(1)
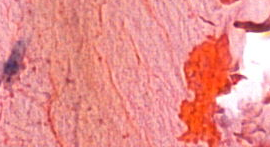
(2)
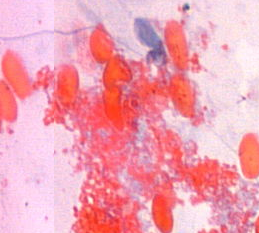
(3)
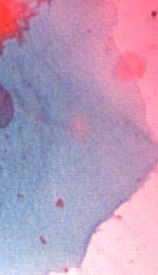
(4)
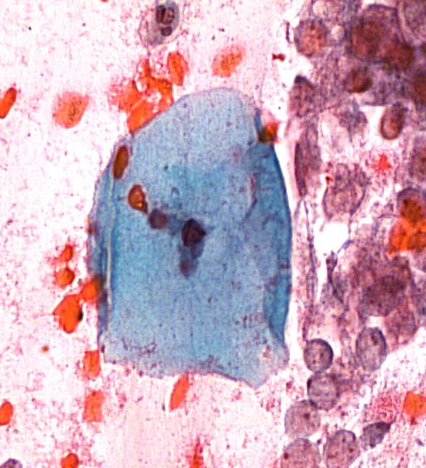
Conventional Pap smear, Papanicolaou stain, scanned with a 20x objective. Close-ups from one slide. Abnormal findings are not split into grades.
Image 1: not suitable for evaluation
Image 2: not suitable for evaluation
Image 3: not suitable for evaluation
Image 4: negative for intraepithelial lesion or malignancy (NILM)